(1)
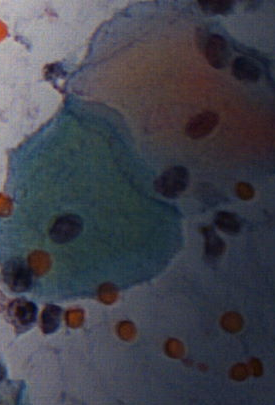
Cervical cytology (conventional smear), Papanicolaou stain.
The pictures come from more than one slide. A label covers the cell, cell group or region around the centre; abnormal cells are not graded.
Negative for intraepithelial lesion or malignancy (NILM).
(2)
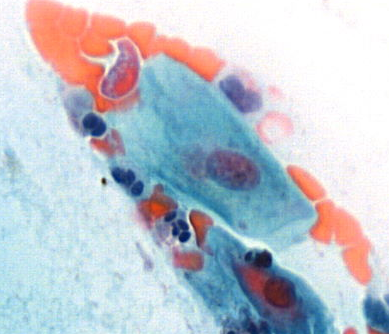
Read as negative for intraepithelial lesion or malignancy (NILM).
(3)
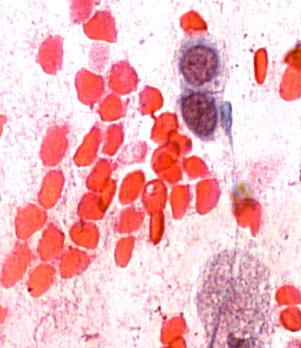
Seen here: not interpretable.
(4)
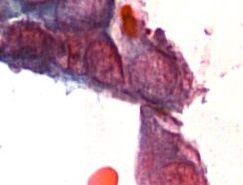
Interpretation: negative for intraepithelial lesion or malignancy (NILM).
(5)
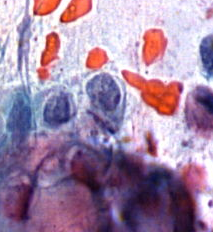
Read as negative for intraepithelial lesion or malignancy (NILM).
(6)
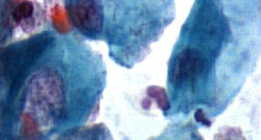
Classified as abnormal cells (epithelial cell abnormality).
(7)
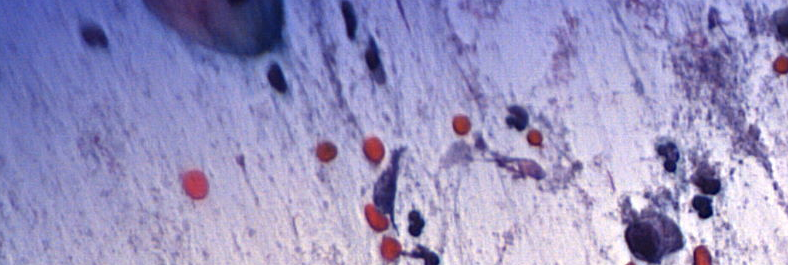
Seen here: not interpretable.
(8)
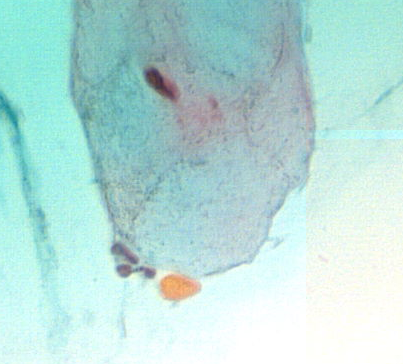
Read as negative for intraepithelial lesion or malignancy (NILM).